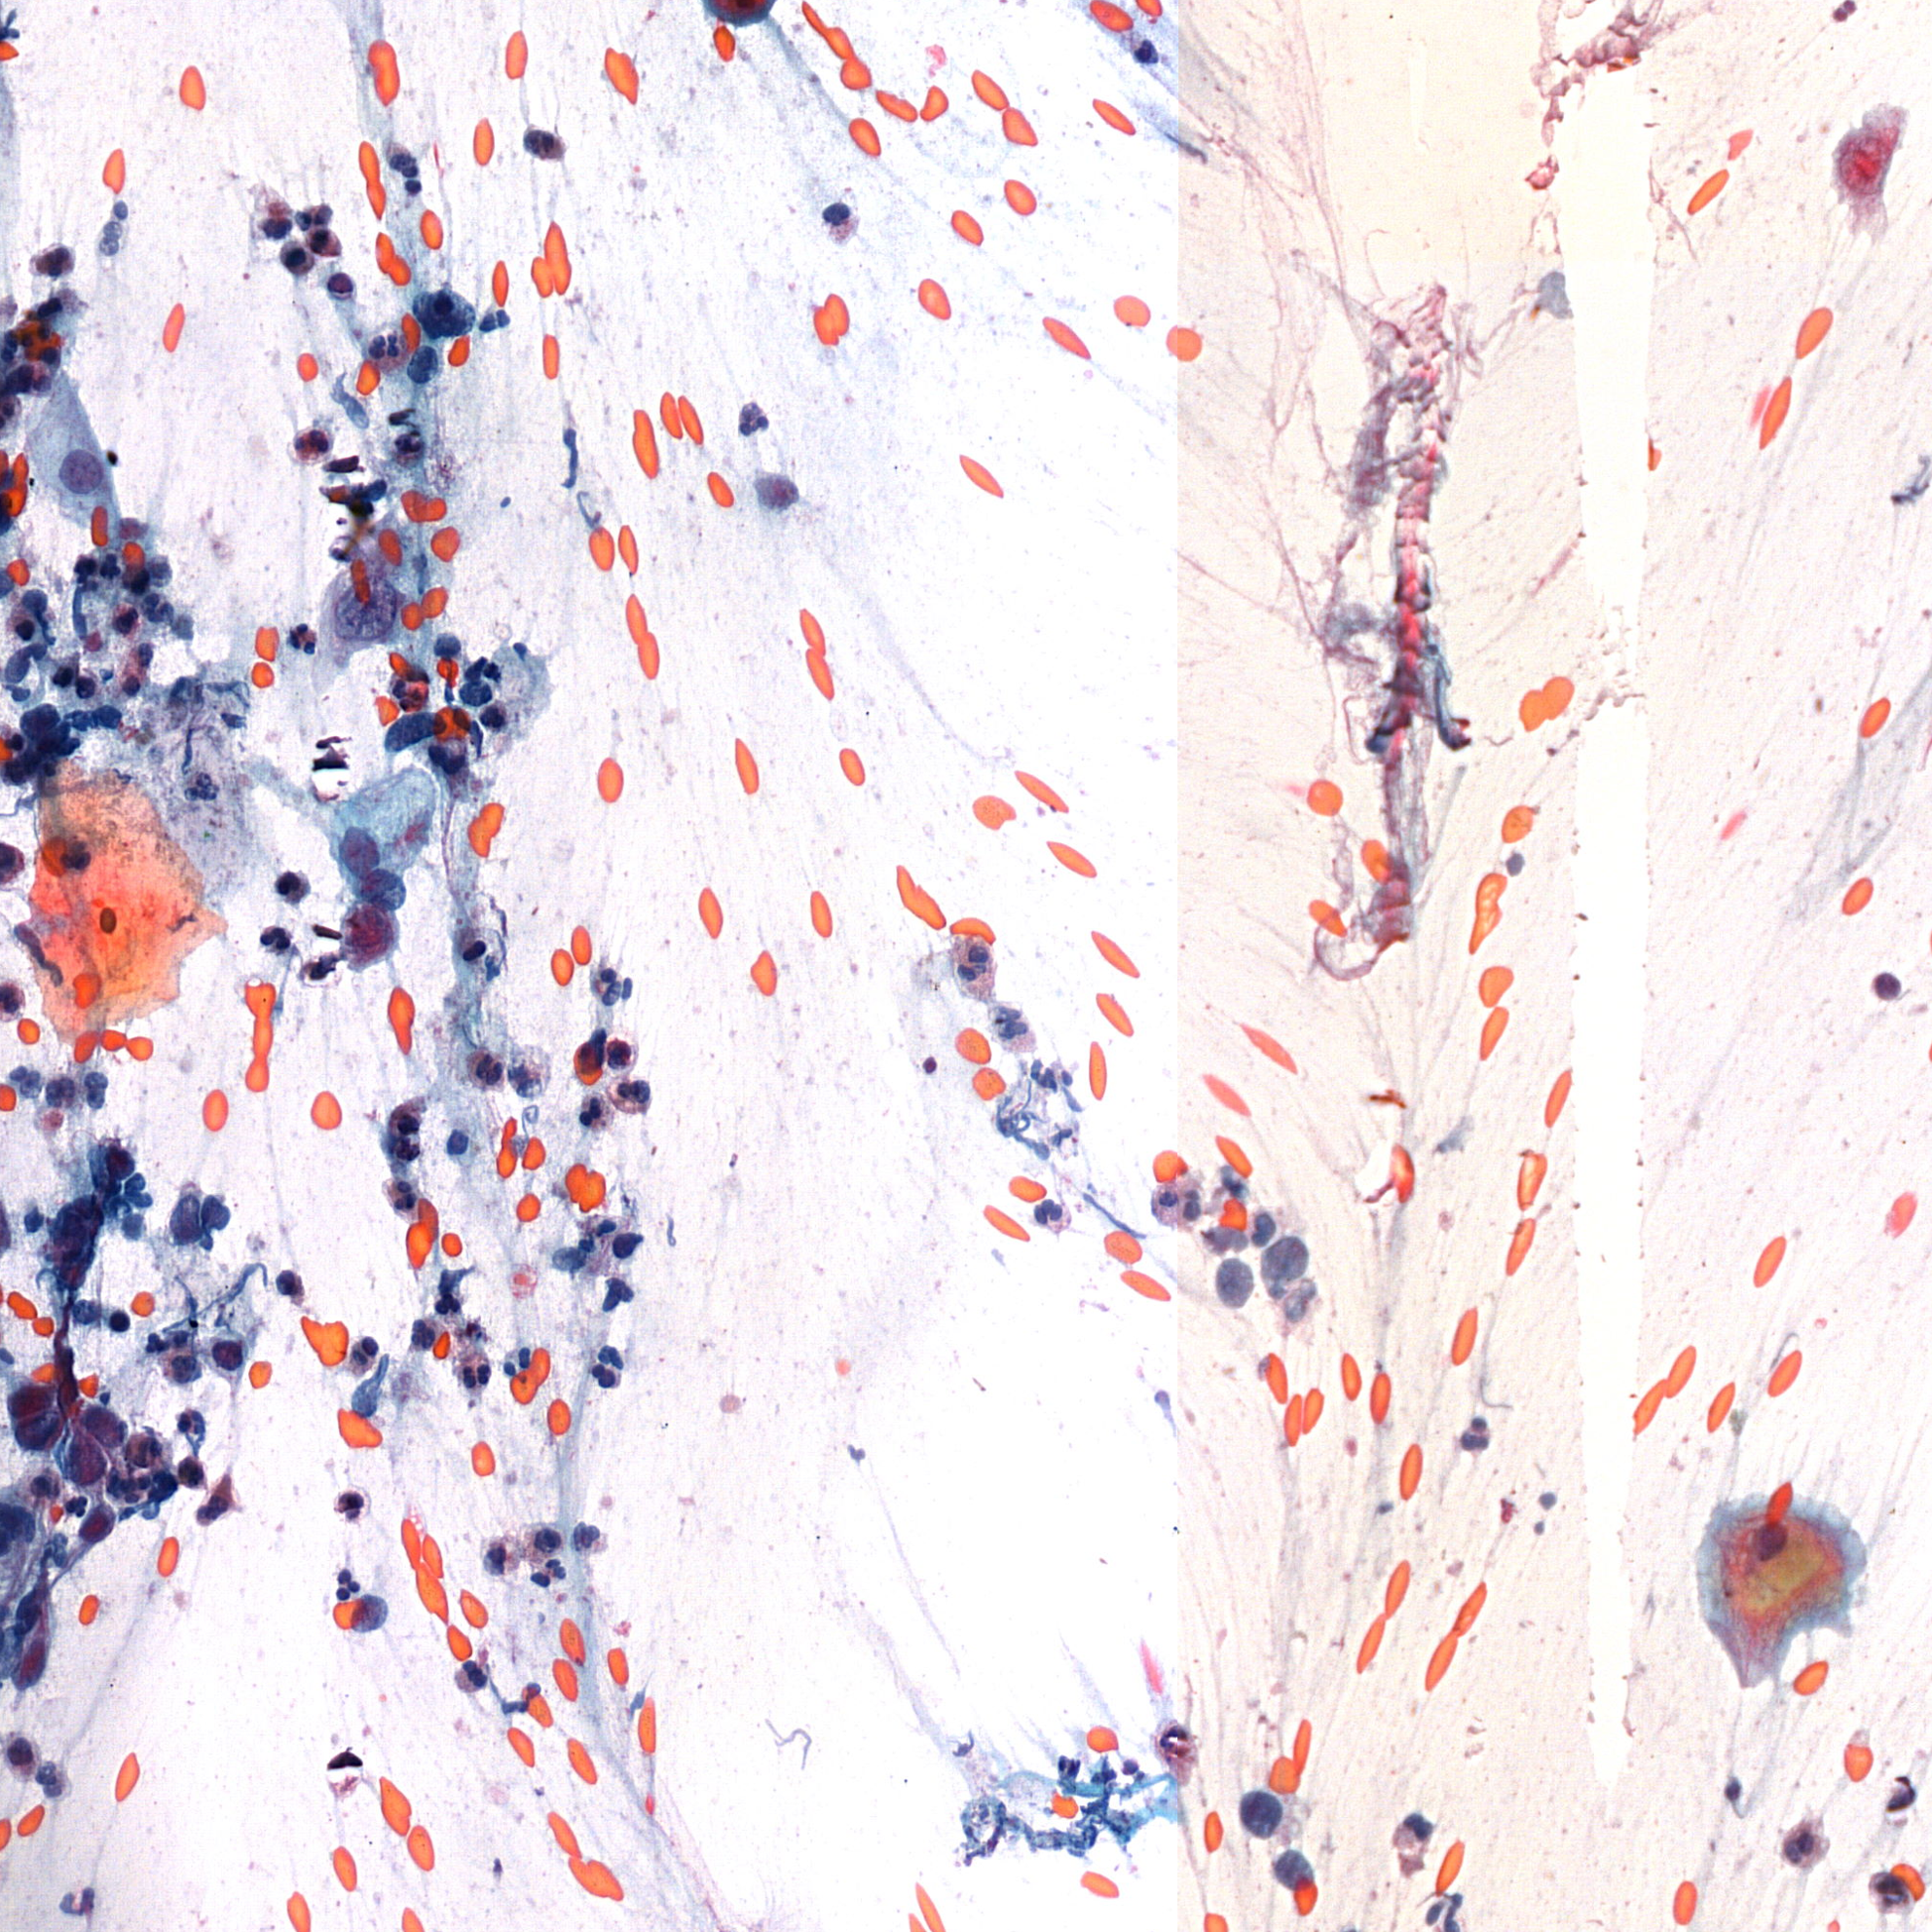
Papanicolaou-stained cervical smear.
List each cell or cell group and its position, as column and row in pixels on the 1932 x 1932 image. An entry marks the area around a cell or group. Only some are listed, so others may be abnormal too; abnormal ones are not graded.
Abnormal cells (epithelial cell abnormality) at column 50, row 438
Abnormal cells (epithelial cell abnormality) at column 387, row 826
No epithelial abnormality (NILM) at column 1783, row 1579
Abnormal cells (epithelial cell abnormality) at column 26, row 1597